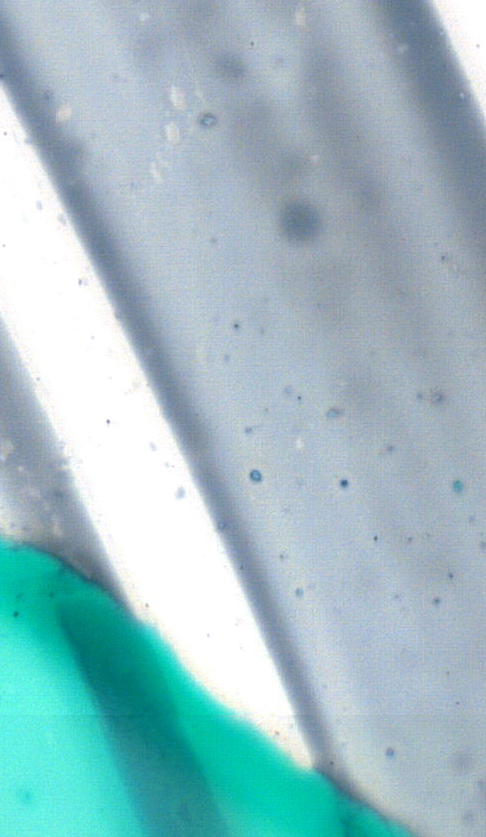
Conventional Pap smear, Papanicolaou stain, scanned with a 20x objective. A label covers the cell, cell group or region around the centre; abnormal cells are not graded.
Interpretation: not interpretable.